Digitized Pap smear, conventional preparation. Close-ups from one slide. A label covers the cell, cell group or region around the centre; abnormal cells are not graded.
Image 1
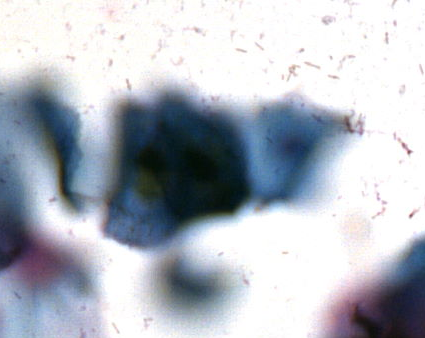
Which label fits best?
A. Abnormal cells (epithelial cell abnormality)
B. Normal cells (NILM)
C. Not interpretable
C. Not interpretable
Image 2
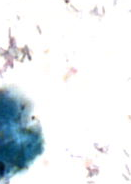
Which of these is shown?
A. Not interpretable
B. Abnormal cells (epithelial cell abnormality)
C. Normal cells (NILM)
A. Not interpretable
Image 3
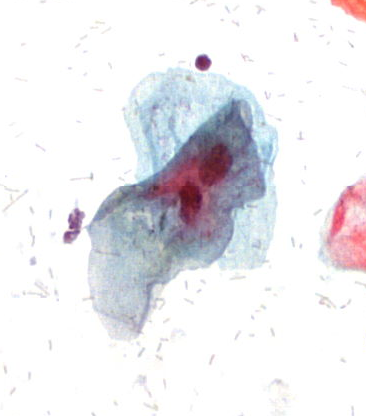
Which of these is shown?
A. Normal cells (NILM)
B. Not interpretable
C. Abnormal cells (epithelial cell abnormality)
A. Normal cells (NILM)